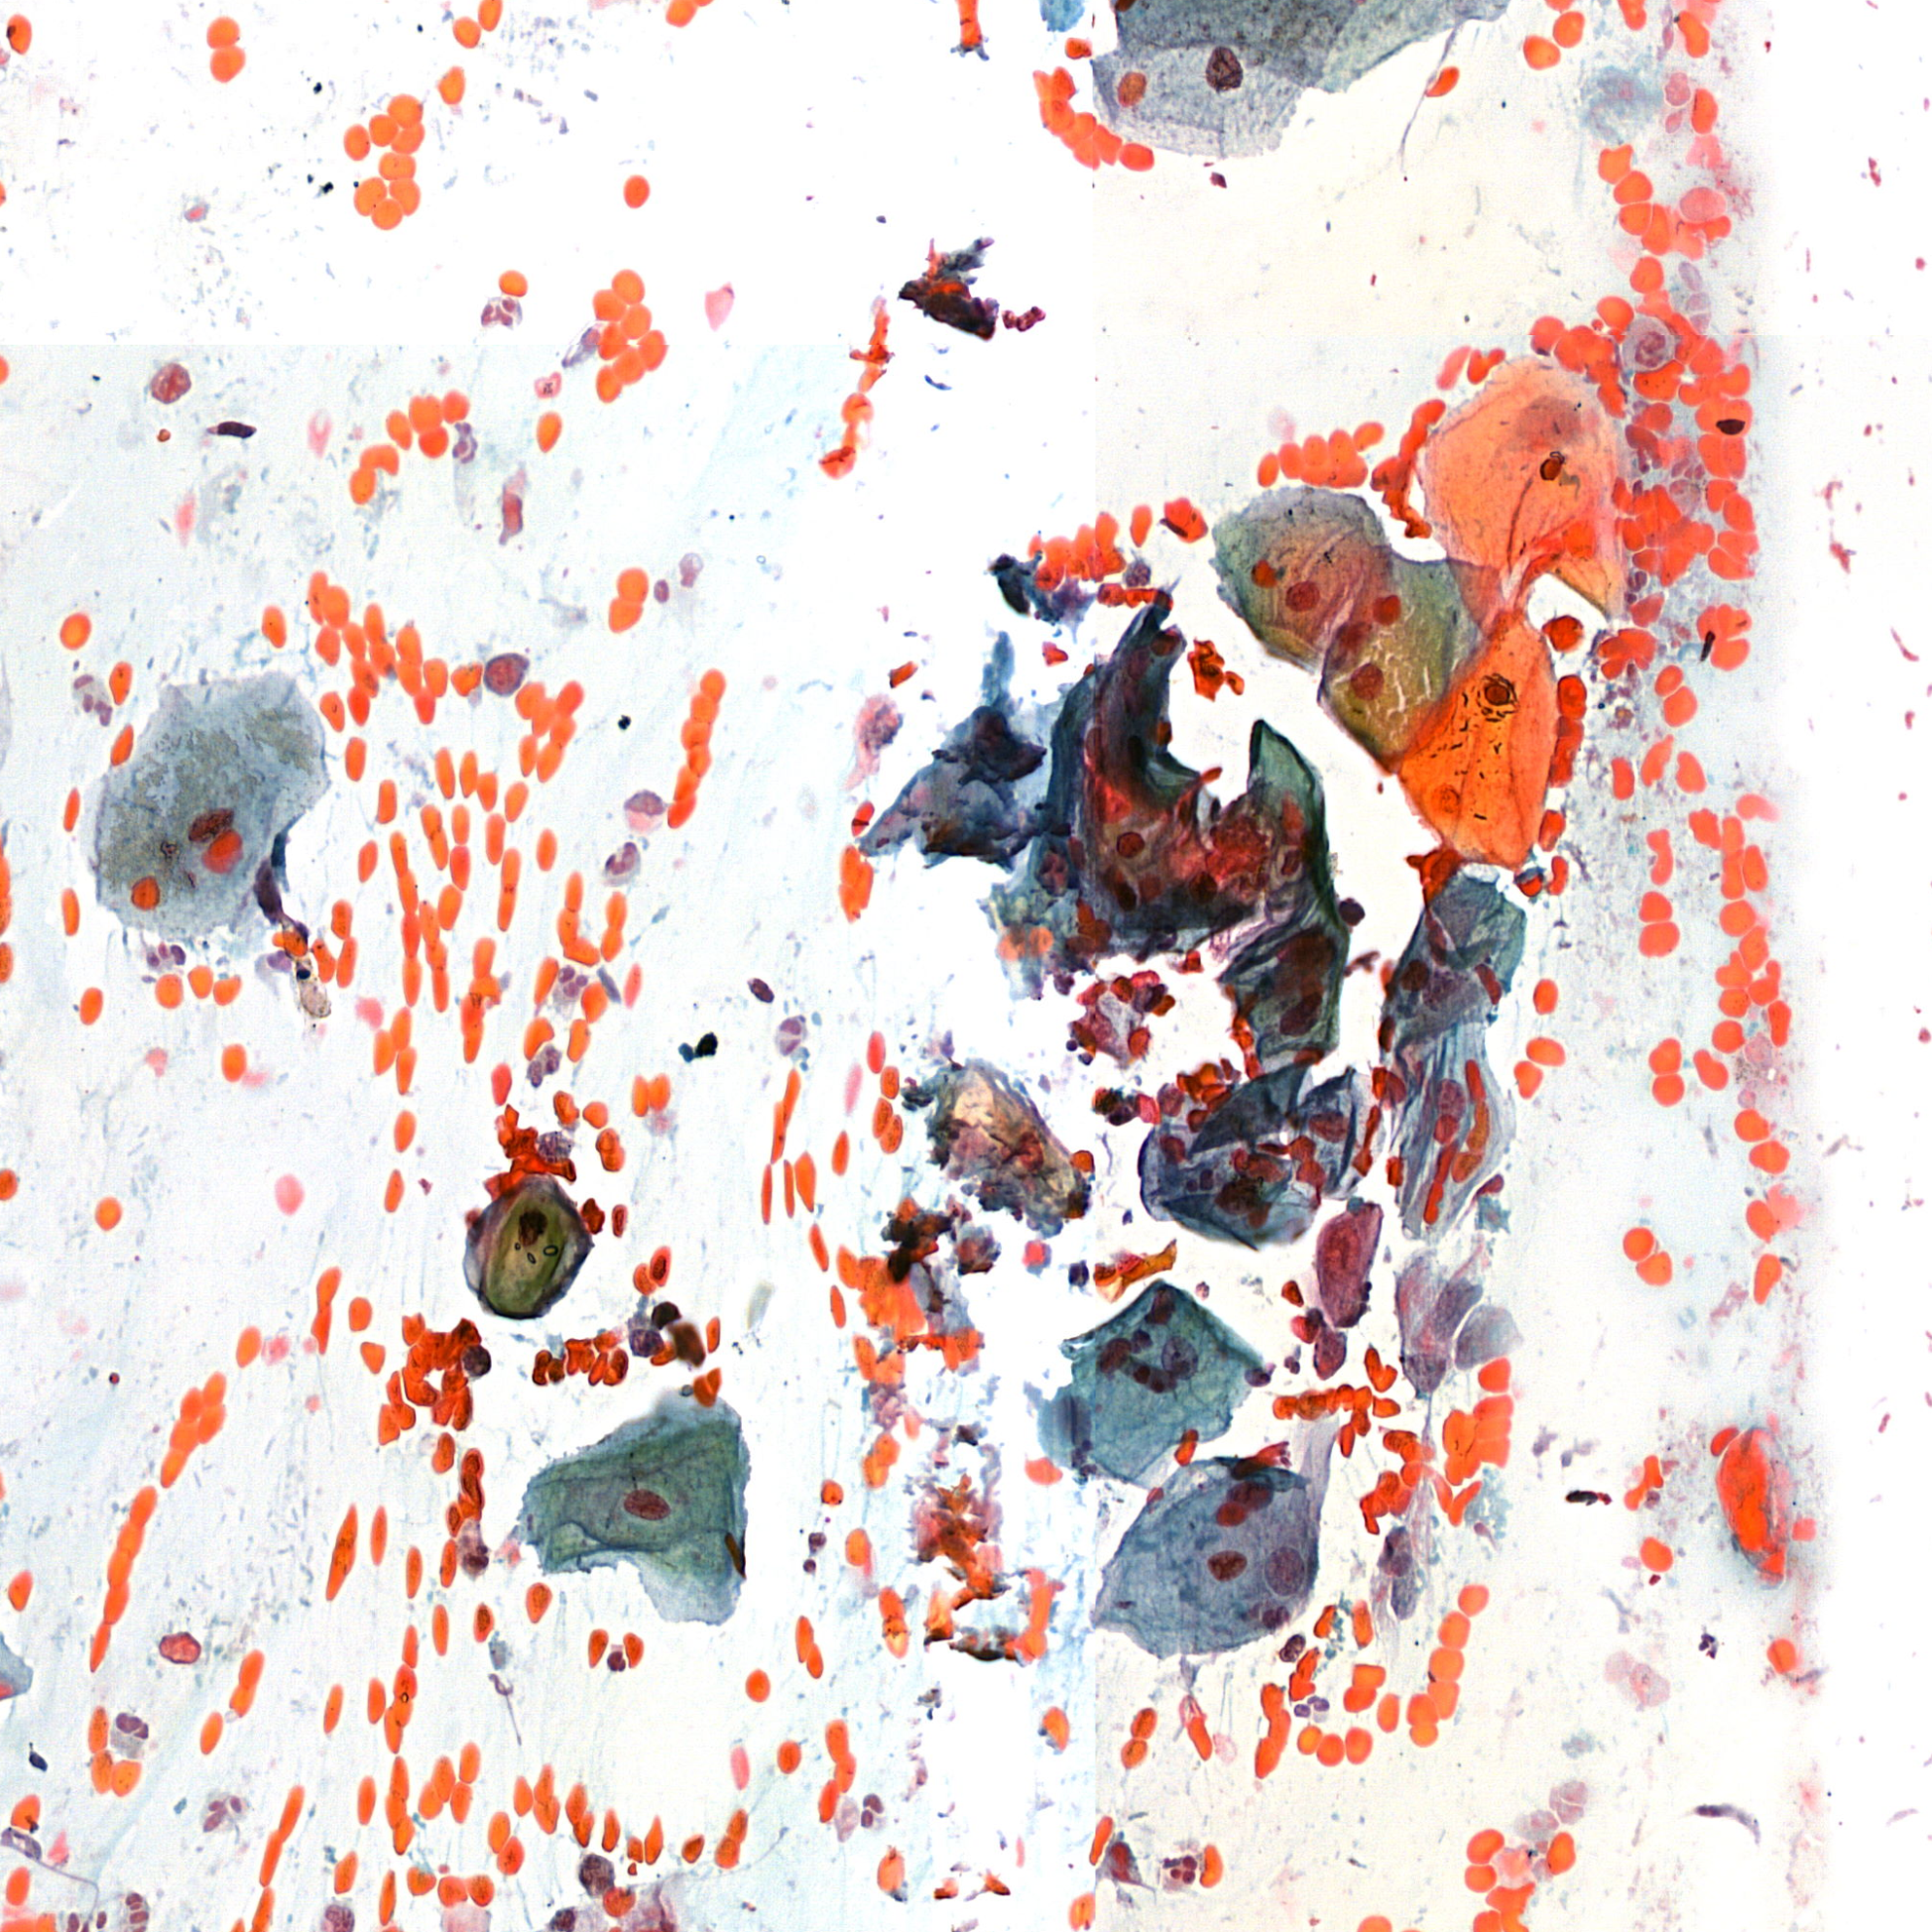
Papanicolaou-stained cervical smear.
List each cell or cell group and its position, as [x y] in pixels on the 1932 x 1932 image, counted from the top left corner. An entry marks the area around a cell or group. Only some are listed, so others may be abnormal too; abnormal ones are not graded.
No epithelial abnormality (NILM): [1353 619]; [209 806]; [1147 1381]; [635 1509]; [1211 1558]